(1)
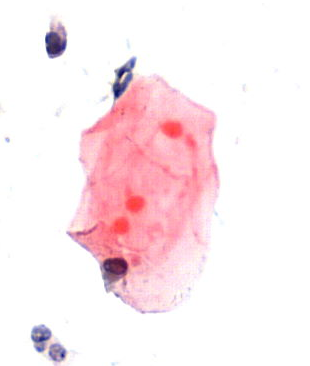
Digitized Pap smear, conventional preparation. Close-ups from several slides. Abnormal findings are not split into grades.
{"screening_result": "normal cells (NILM)"}
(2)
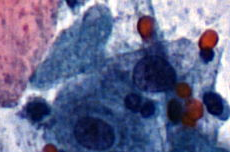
{"screening_result": "abnormal cells (epithelial cell abnormality)"}
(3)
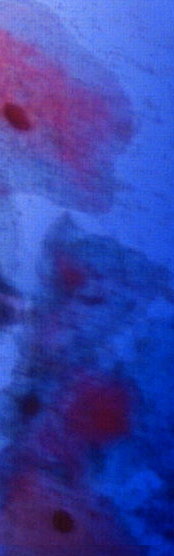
{"screening_result": "not interpretable"}